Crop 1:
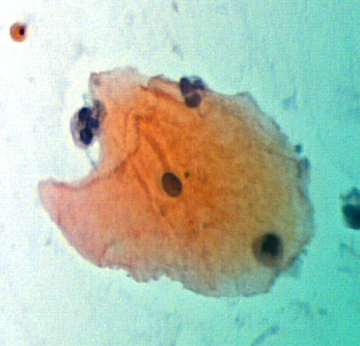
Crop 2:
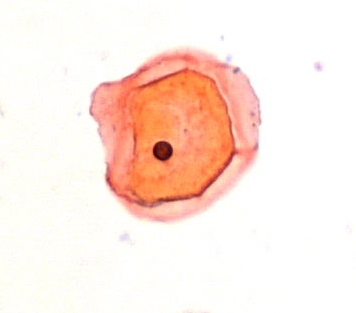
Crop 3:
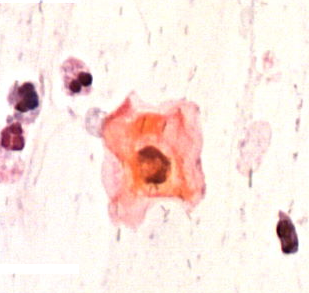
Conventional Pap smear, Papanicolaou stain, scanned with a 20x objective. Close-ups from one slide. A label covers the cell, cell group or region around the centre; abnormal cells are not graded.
Crop 1: normal, NILM
Crop 2: normal, NILM
Crop 3: abnormal cells (epithelial cell abnormality)